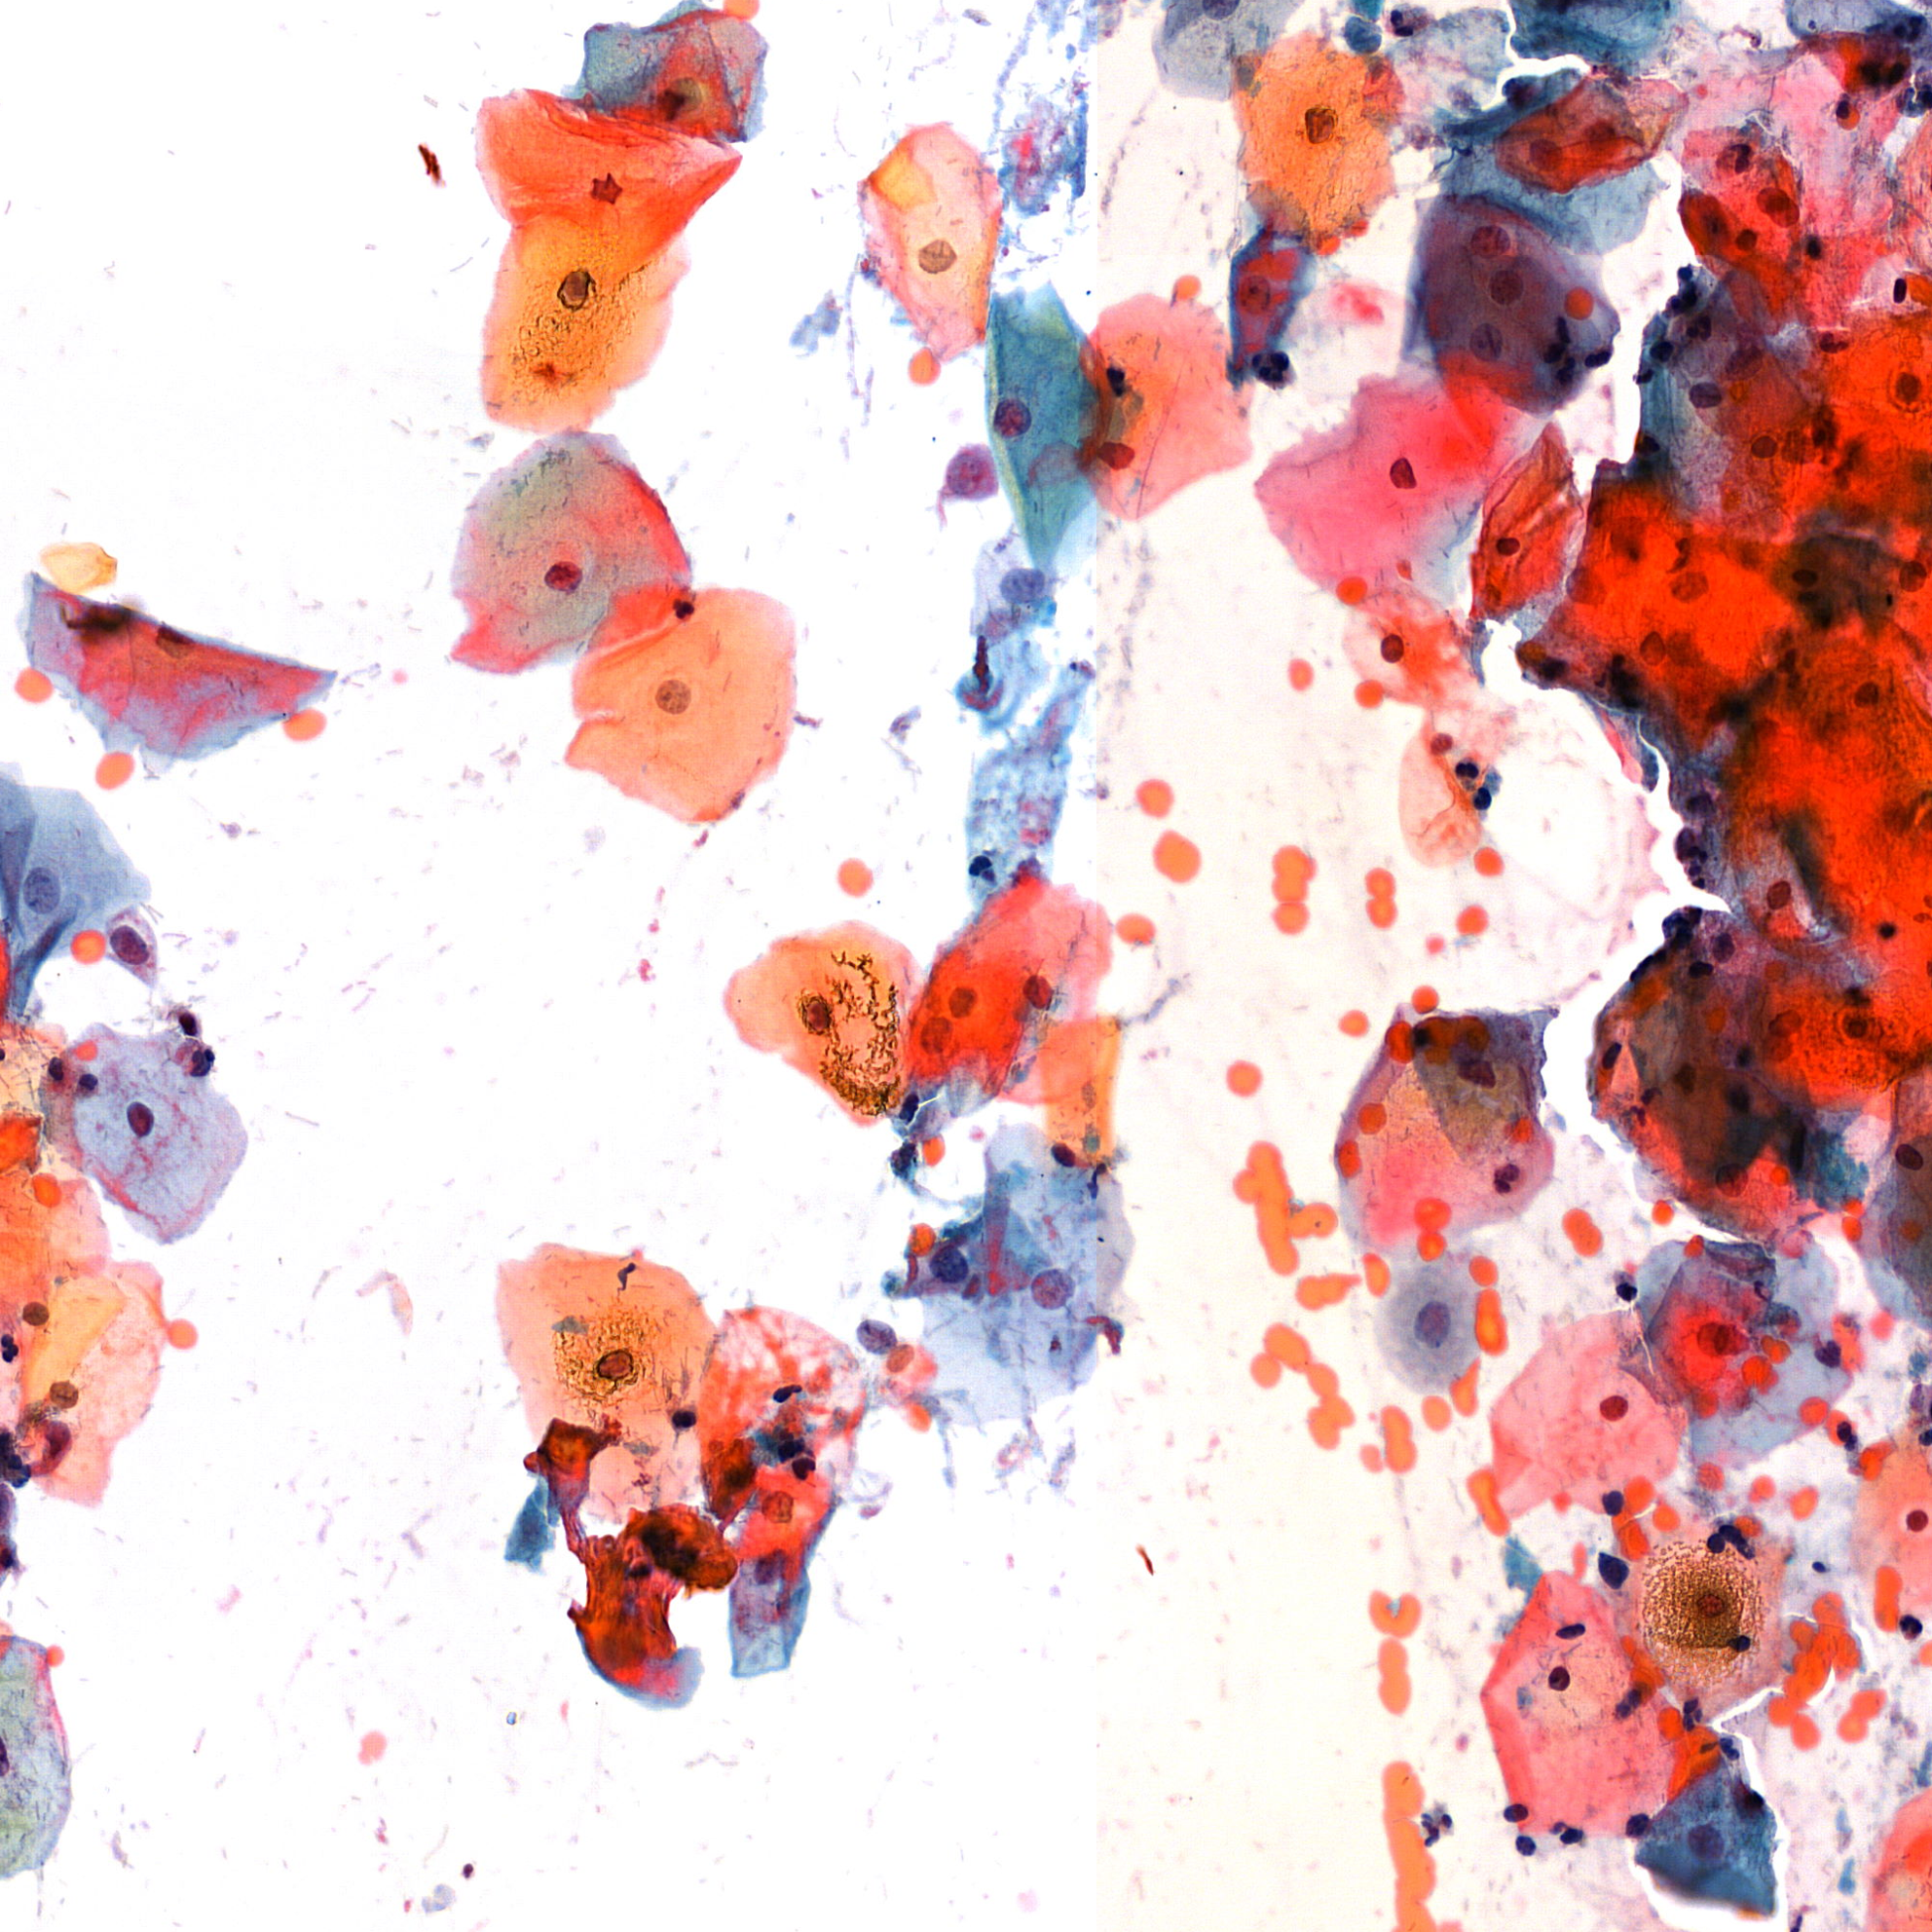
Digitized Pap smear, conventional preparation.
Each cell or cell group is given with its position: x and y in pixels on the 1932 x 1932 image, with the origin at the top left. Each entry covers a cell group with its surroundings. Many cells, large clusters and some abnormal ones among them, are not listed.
Normal, NILM: x=1368, y=494; x=563, y=544; x=168, y=1133; x=1024, y=1271